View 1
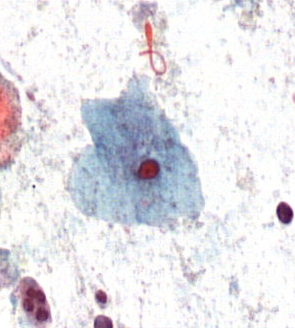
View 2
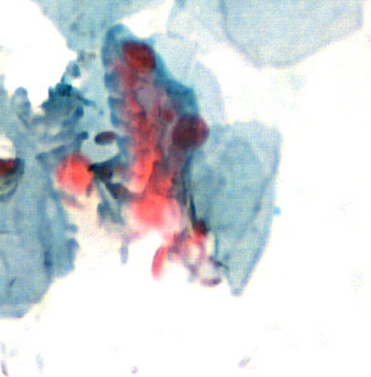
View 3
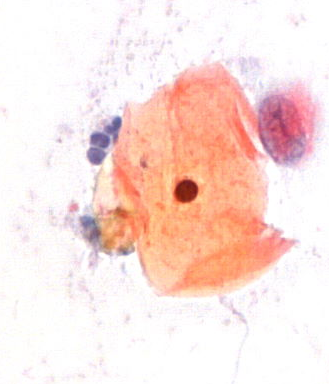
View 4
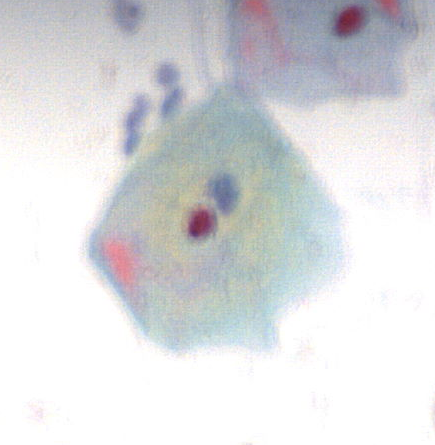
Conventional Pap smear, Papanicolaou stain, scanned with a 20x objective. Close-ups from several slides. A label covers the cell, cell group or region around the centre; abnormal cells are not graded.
View 1: normal, NILM
View 2: normal, NILM
View 3: not interpretable
View 4: not interpretable